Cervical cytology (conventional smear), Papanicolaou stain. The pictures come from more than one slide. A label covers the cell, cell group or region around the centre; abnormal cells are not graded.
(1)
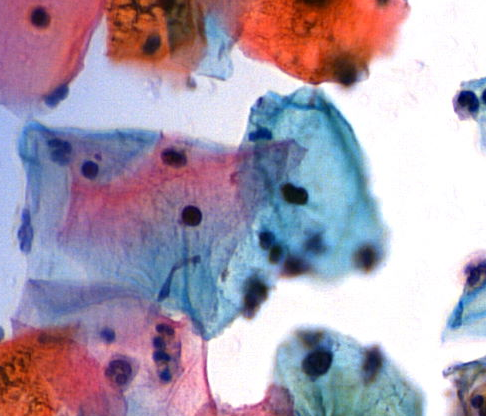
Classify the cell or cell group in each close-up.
Normal cells (NILM).
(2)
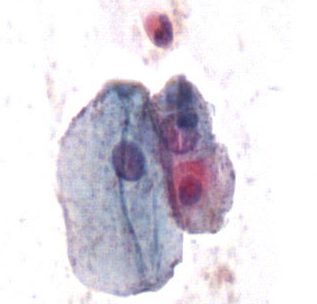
Classified as normal cells (NILM).
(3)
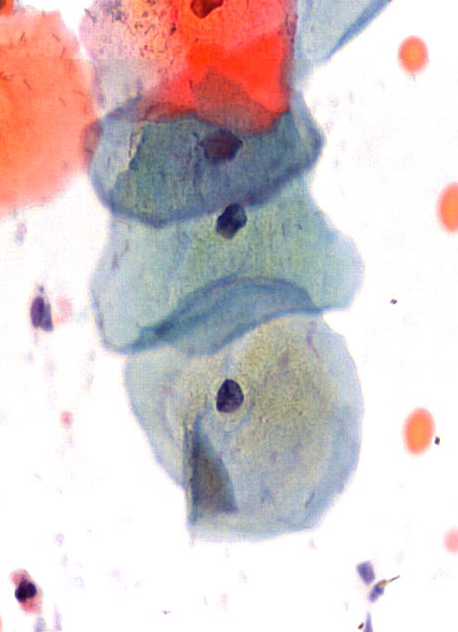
Read as normal cells (NILM).
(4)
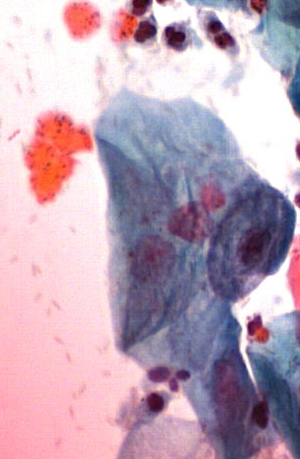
Seen here: normal cells (NILM).
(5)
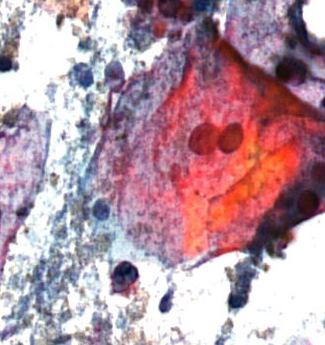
Interpretation: normal cells (NILM).
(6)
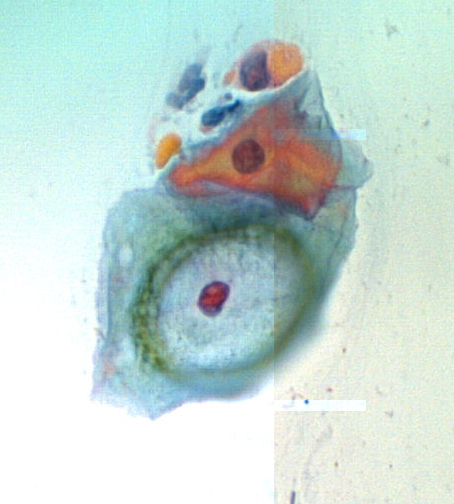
Seen here: normal cells (NILM).